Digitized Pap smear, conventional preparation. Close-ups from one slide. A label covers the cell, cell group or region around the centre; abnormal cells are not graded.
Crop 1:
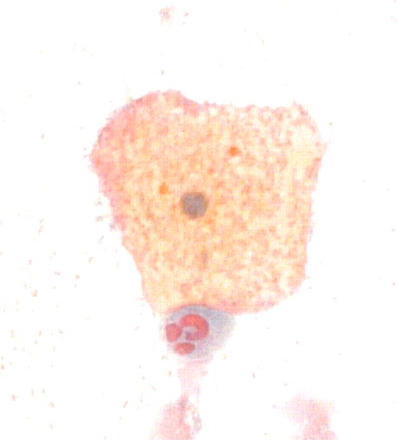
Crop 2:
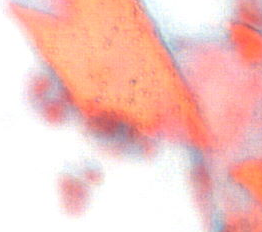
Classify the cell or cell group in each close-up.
Crop 1: no epithelial abnormality (NILM)
Crop 2: not suitable for evaluation